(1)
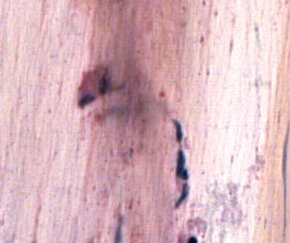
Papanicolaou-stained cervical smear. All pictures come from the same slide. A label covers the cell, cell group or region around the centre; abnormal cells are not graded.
Interpretation: not suitable for evaluation.
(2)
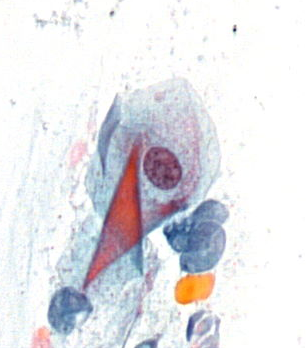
Seen here: normal cells (NILM).